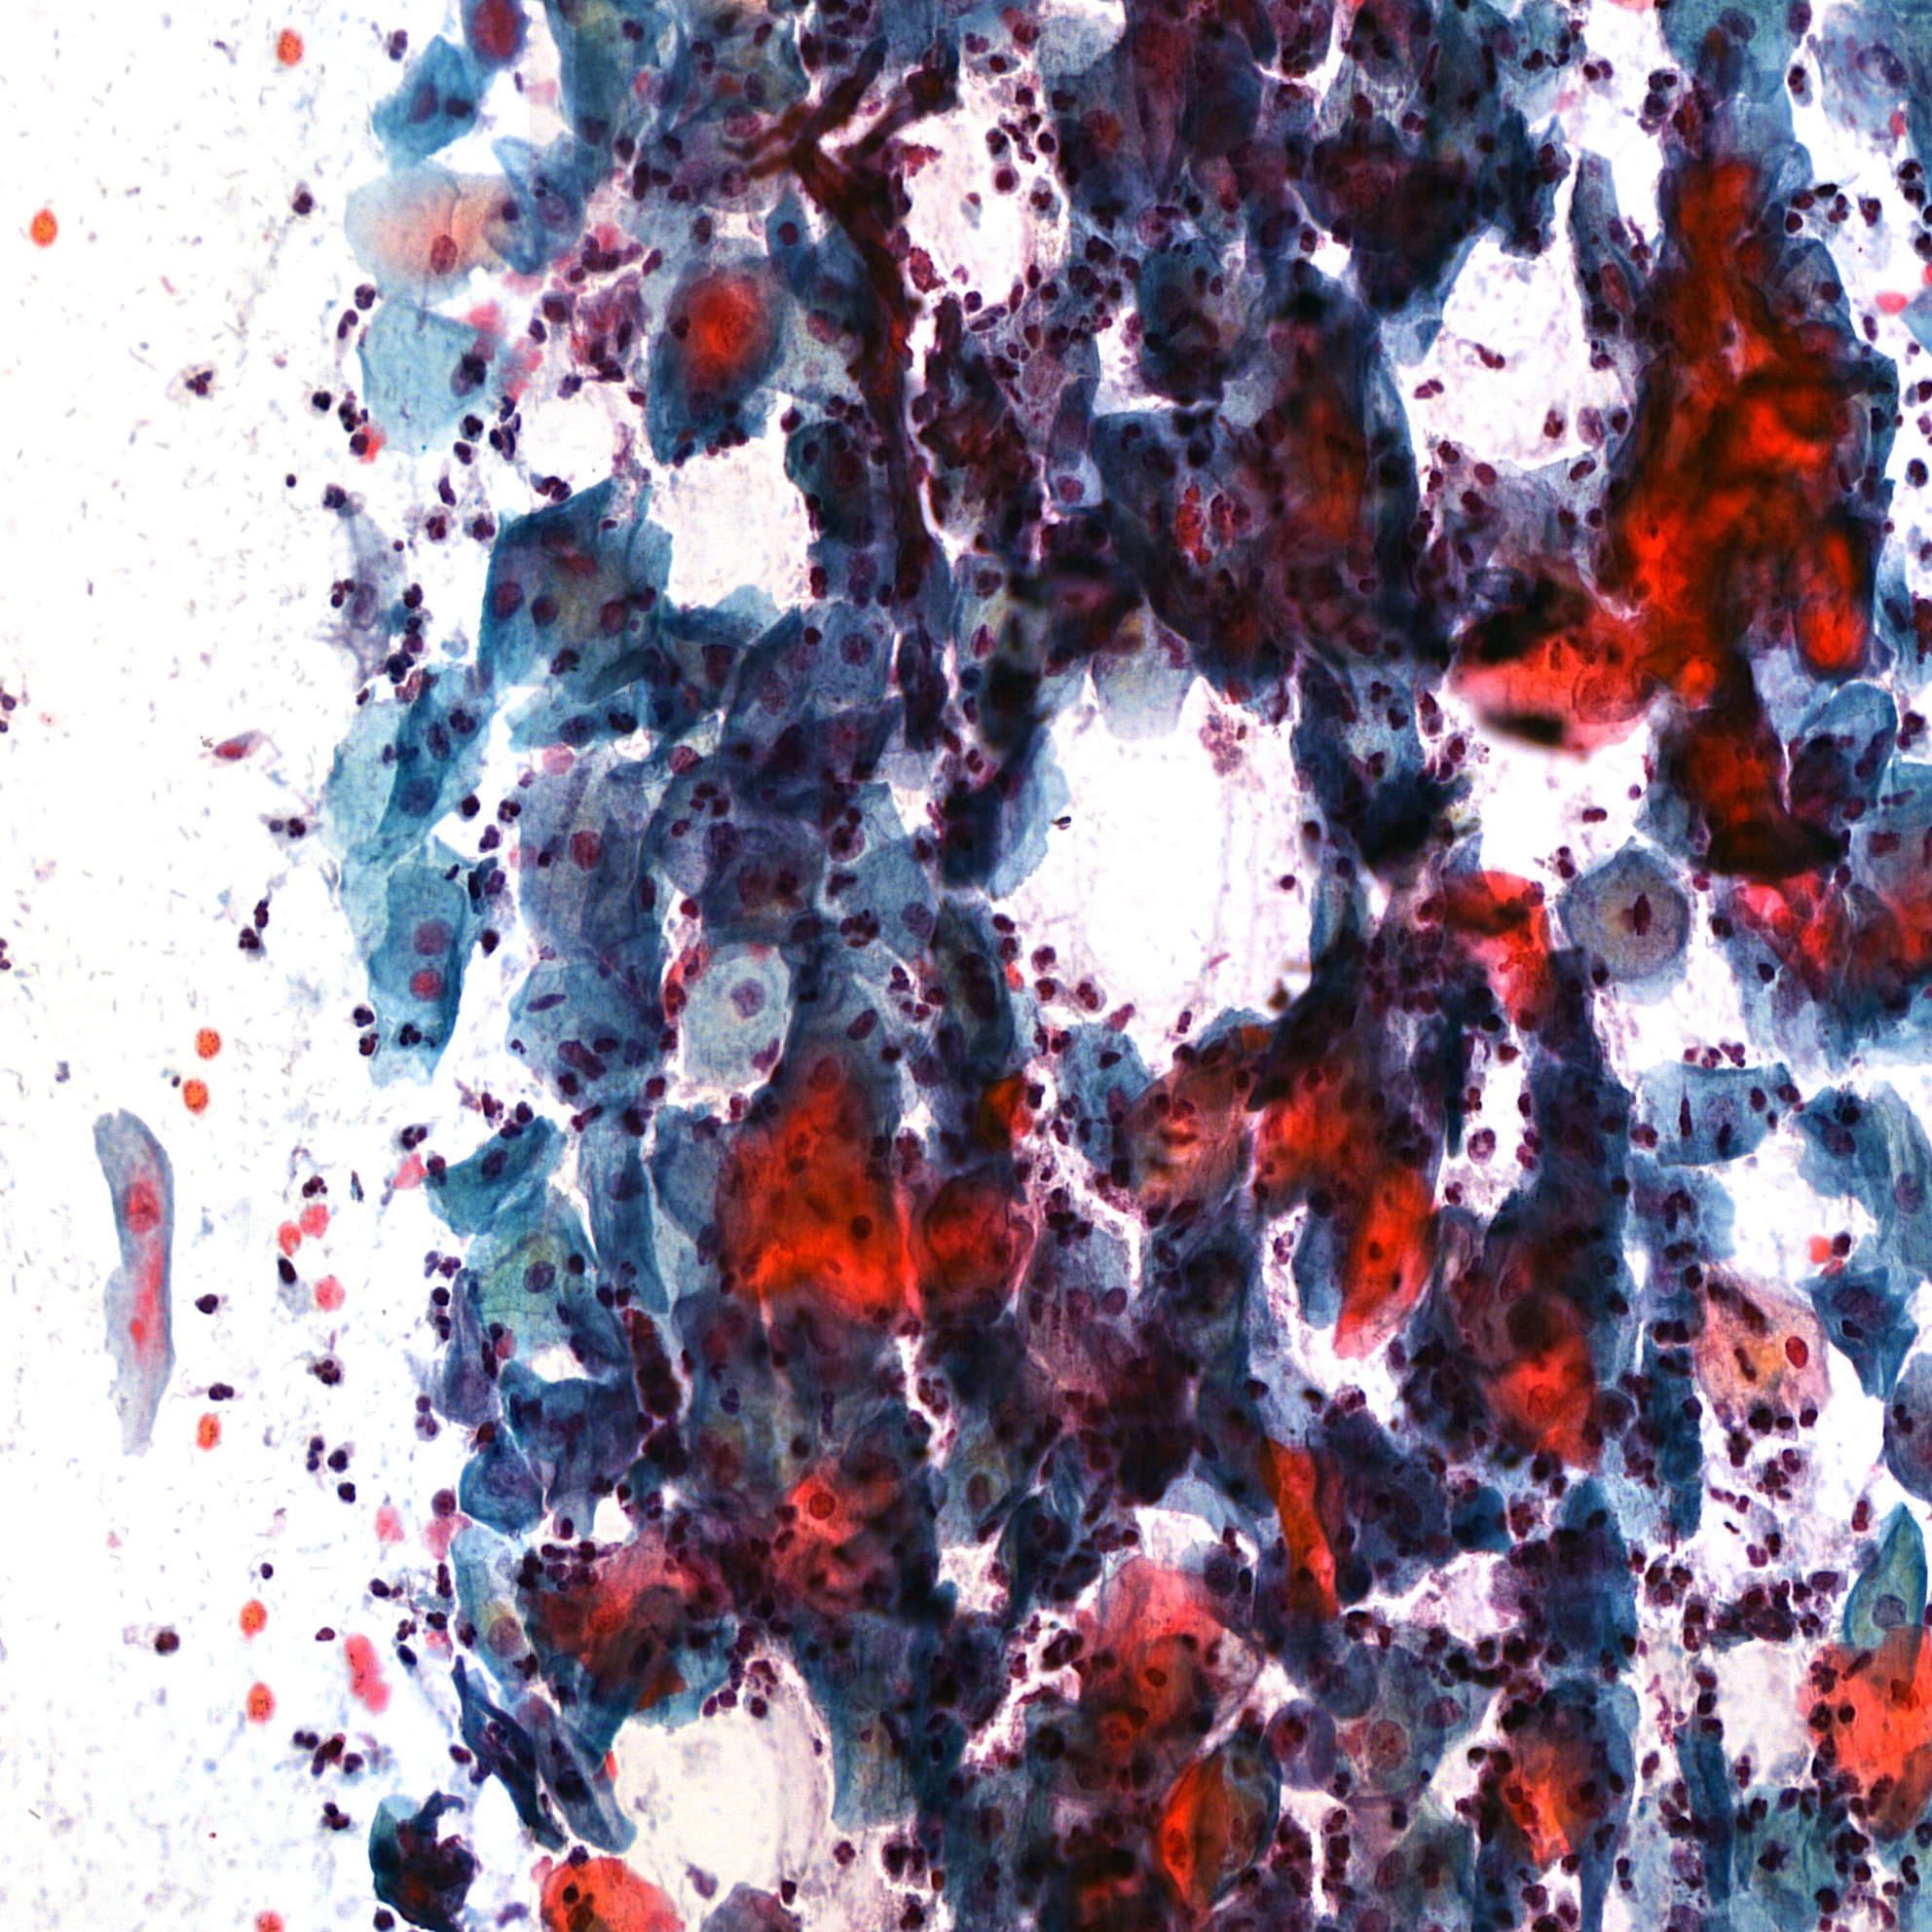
Papanicolaou-stained cervical smear.
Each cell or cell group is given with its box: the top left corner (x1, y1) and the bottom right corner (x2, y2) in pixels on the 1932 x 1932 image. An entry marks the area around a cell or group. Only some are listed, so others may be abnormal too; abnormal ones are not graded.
1. Abnormal cells (epithelial cell abnormality): x1=10, y1=1030, x2=261, y2=1352
2. Normal cells (NILM): x1=1764, y1=1439, x2=1932, y2=1751